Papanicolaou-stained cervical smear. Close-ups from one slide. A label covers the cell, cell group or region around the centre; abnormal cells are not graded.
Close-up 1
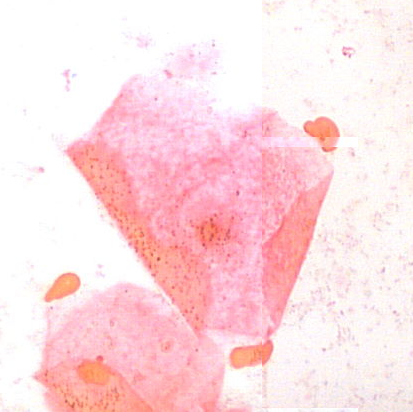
Screening result: unsuitable for assessment
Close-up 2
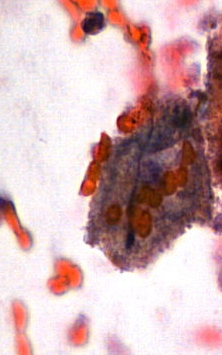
Screening result: unsuitable for assessment
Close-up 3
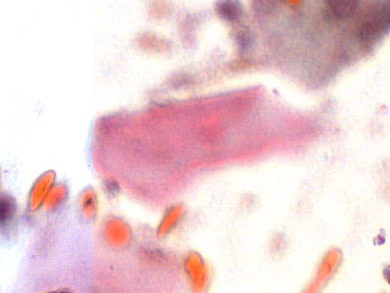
Screening result: unsuitable for assessment
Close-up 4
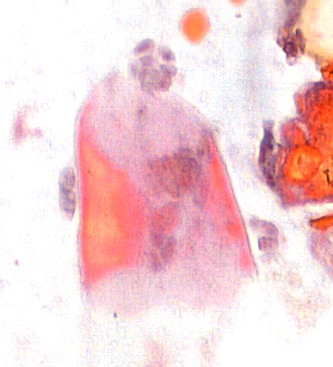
Screening result: unsuitable for assessment
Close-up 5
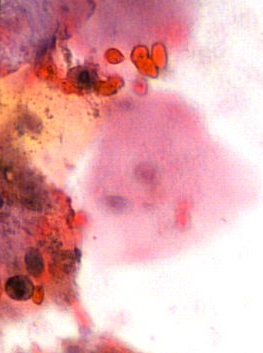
Screening result: unsuitable for assessment
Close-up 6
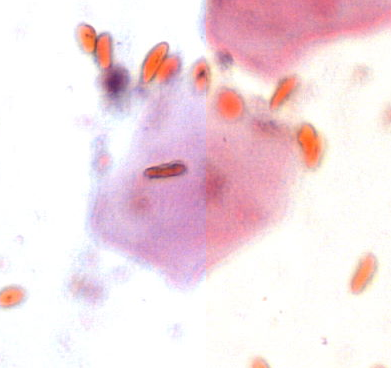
Screening result: unsuitable for assessment
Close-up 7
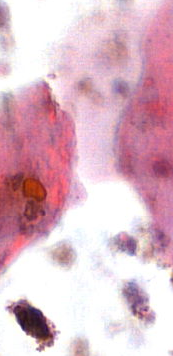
Screening result: unsuitable for assessment
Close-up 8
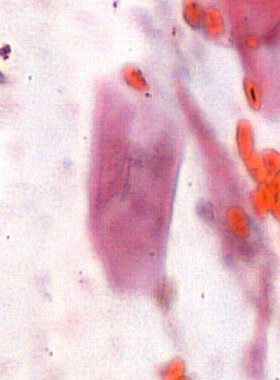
Screening result: unsuitable for assessment